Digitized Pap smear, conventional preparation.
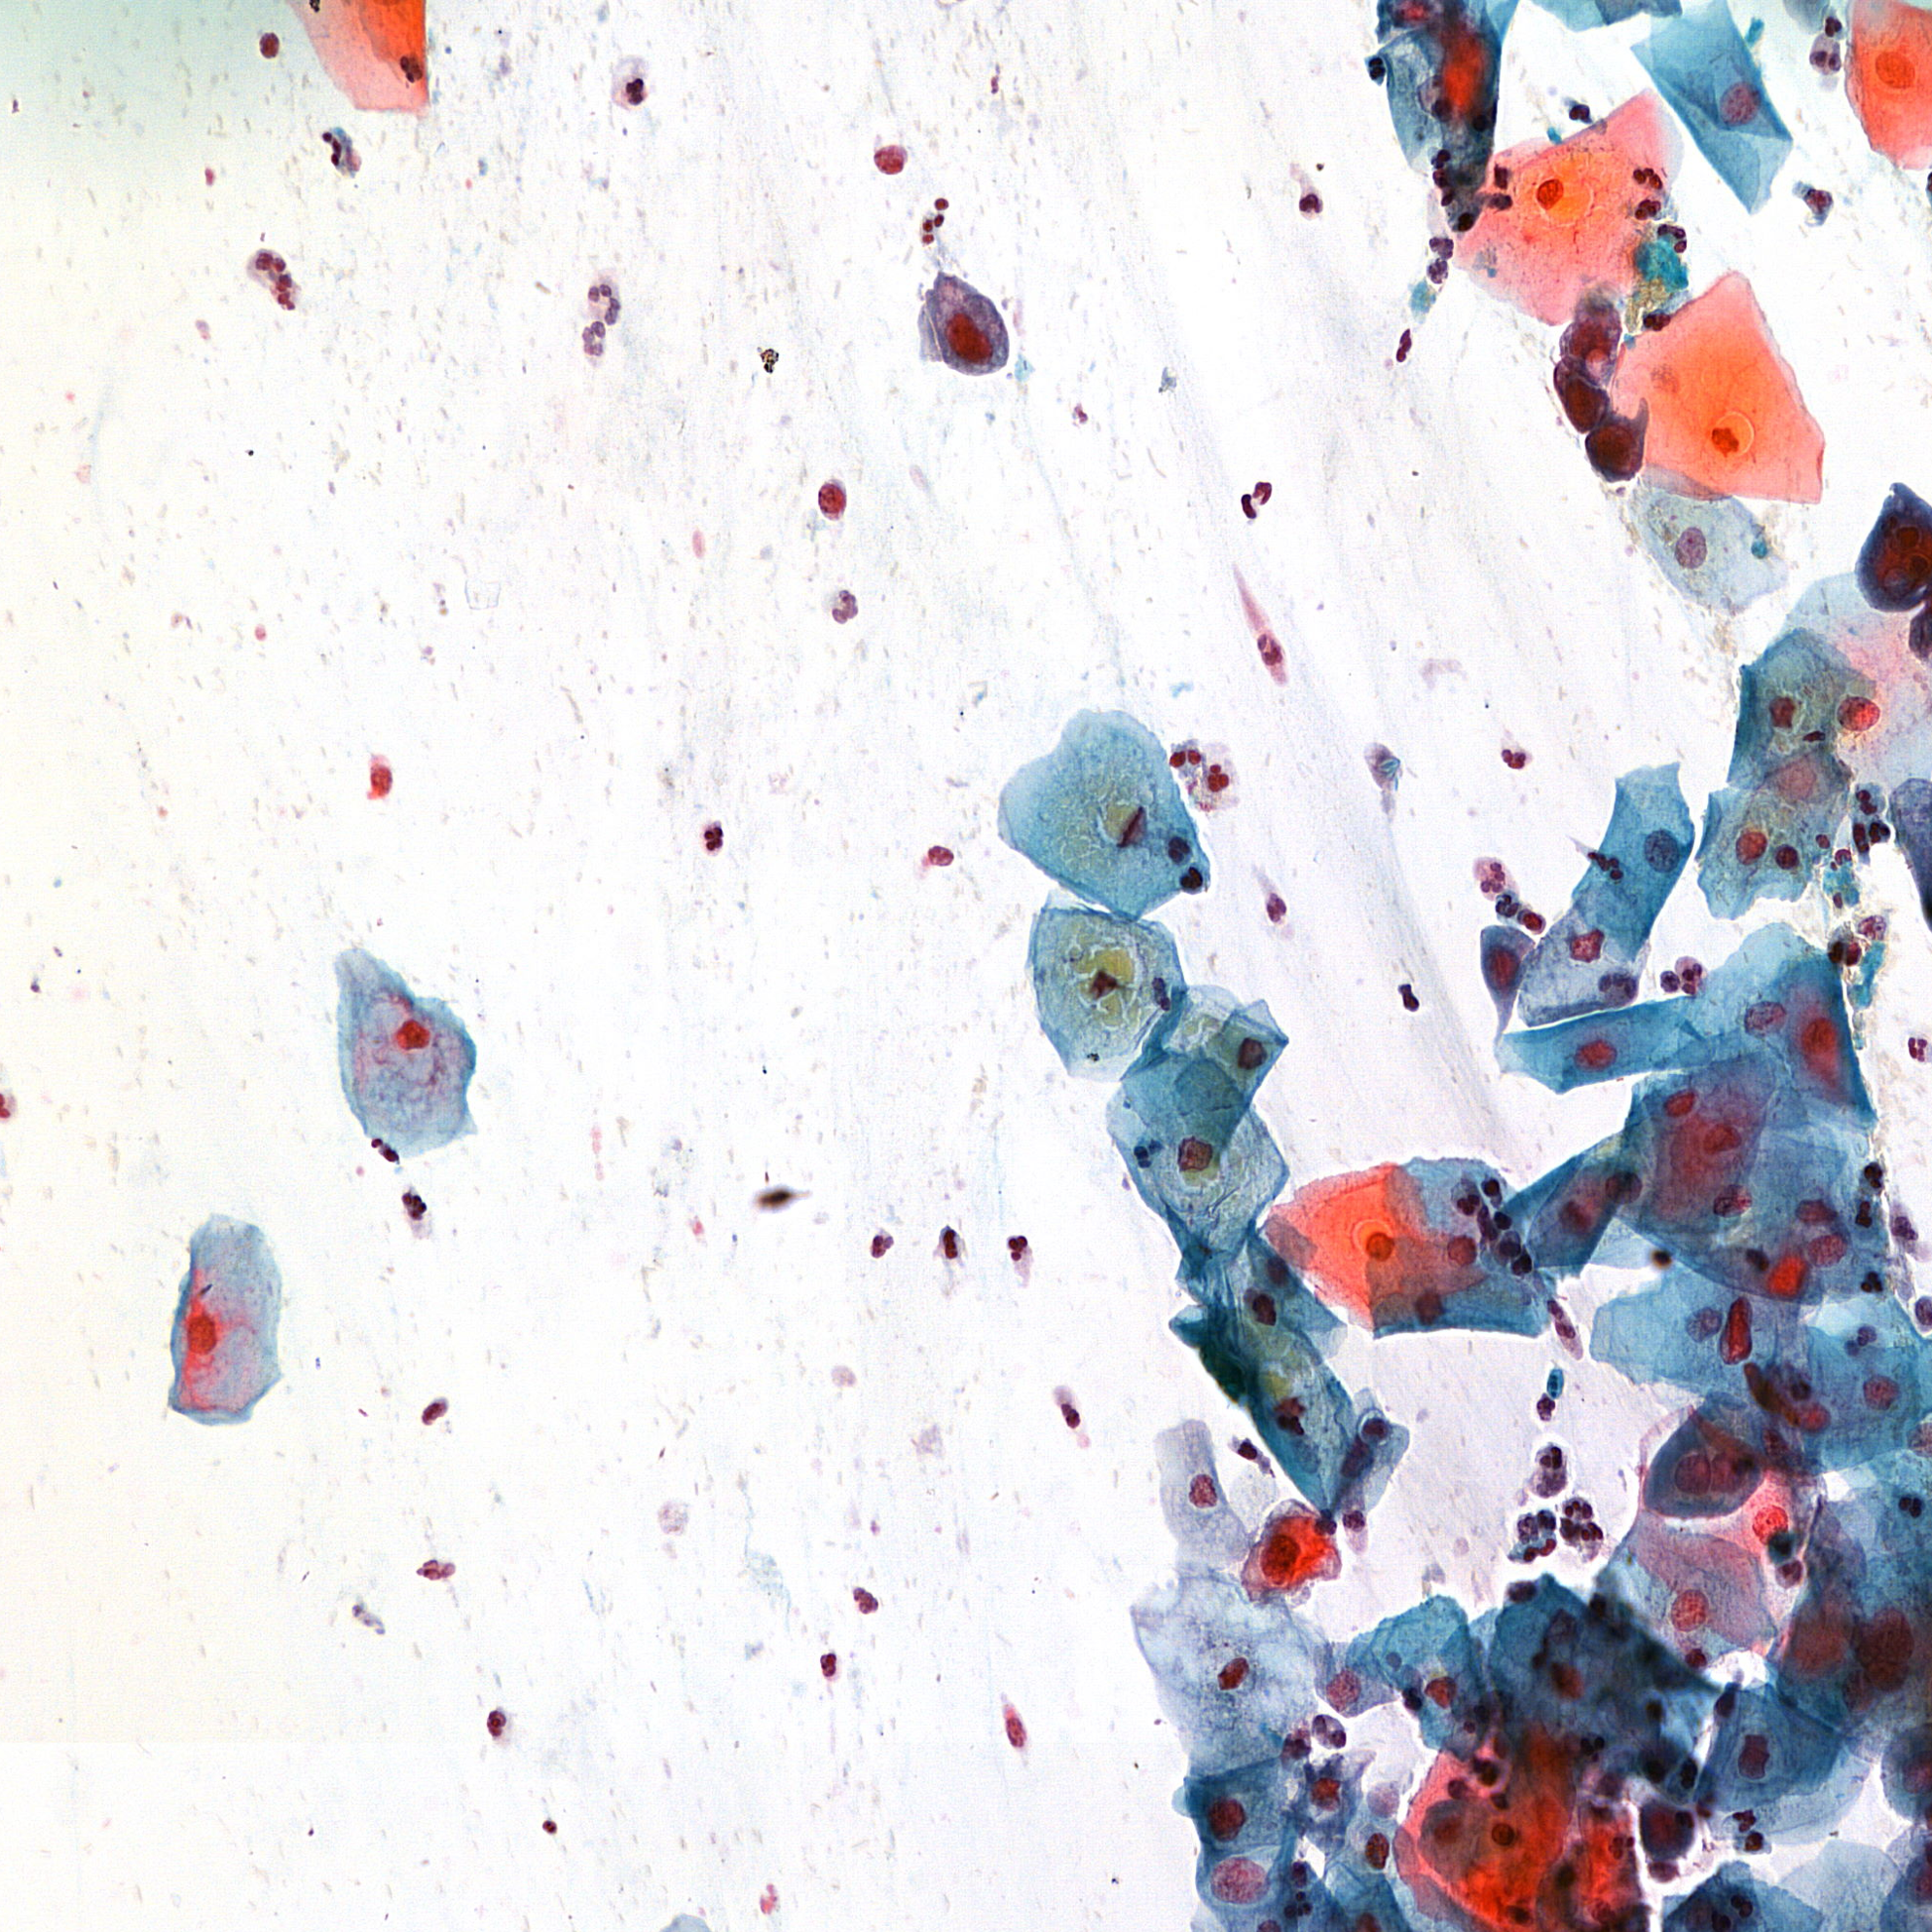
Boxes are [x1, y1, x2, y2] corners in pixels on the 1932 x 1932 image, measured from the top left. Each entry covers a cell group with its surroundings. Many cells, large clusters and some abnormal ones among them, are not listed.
1. Normal, NILM: [248, 882, 559, 1239]
2. Normal, NILM: [80, 1123, 366, 1508]